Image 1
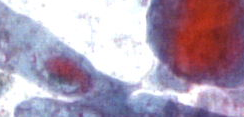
Cervical cytology (conventional smear), Papanicolaou stain.
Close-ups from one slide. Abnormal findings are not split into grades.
Interpretation: not interpretable.
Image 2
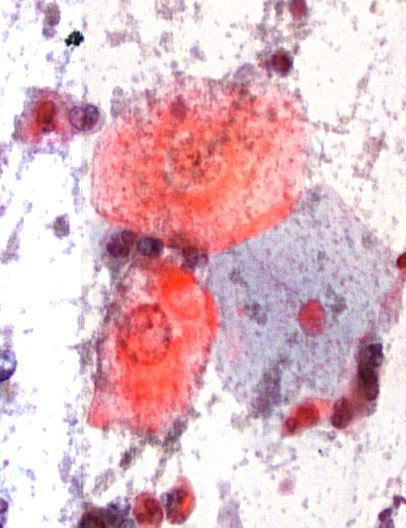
Not interpretable.
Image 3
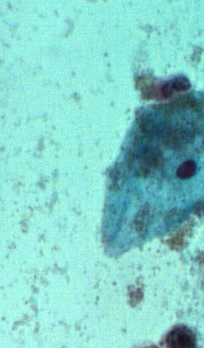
Interpretation: not interpretable.
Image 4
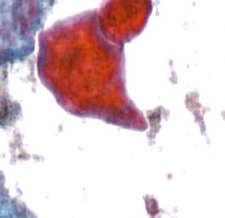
Not interpretable.